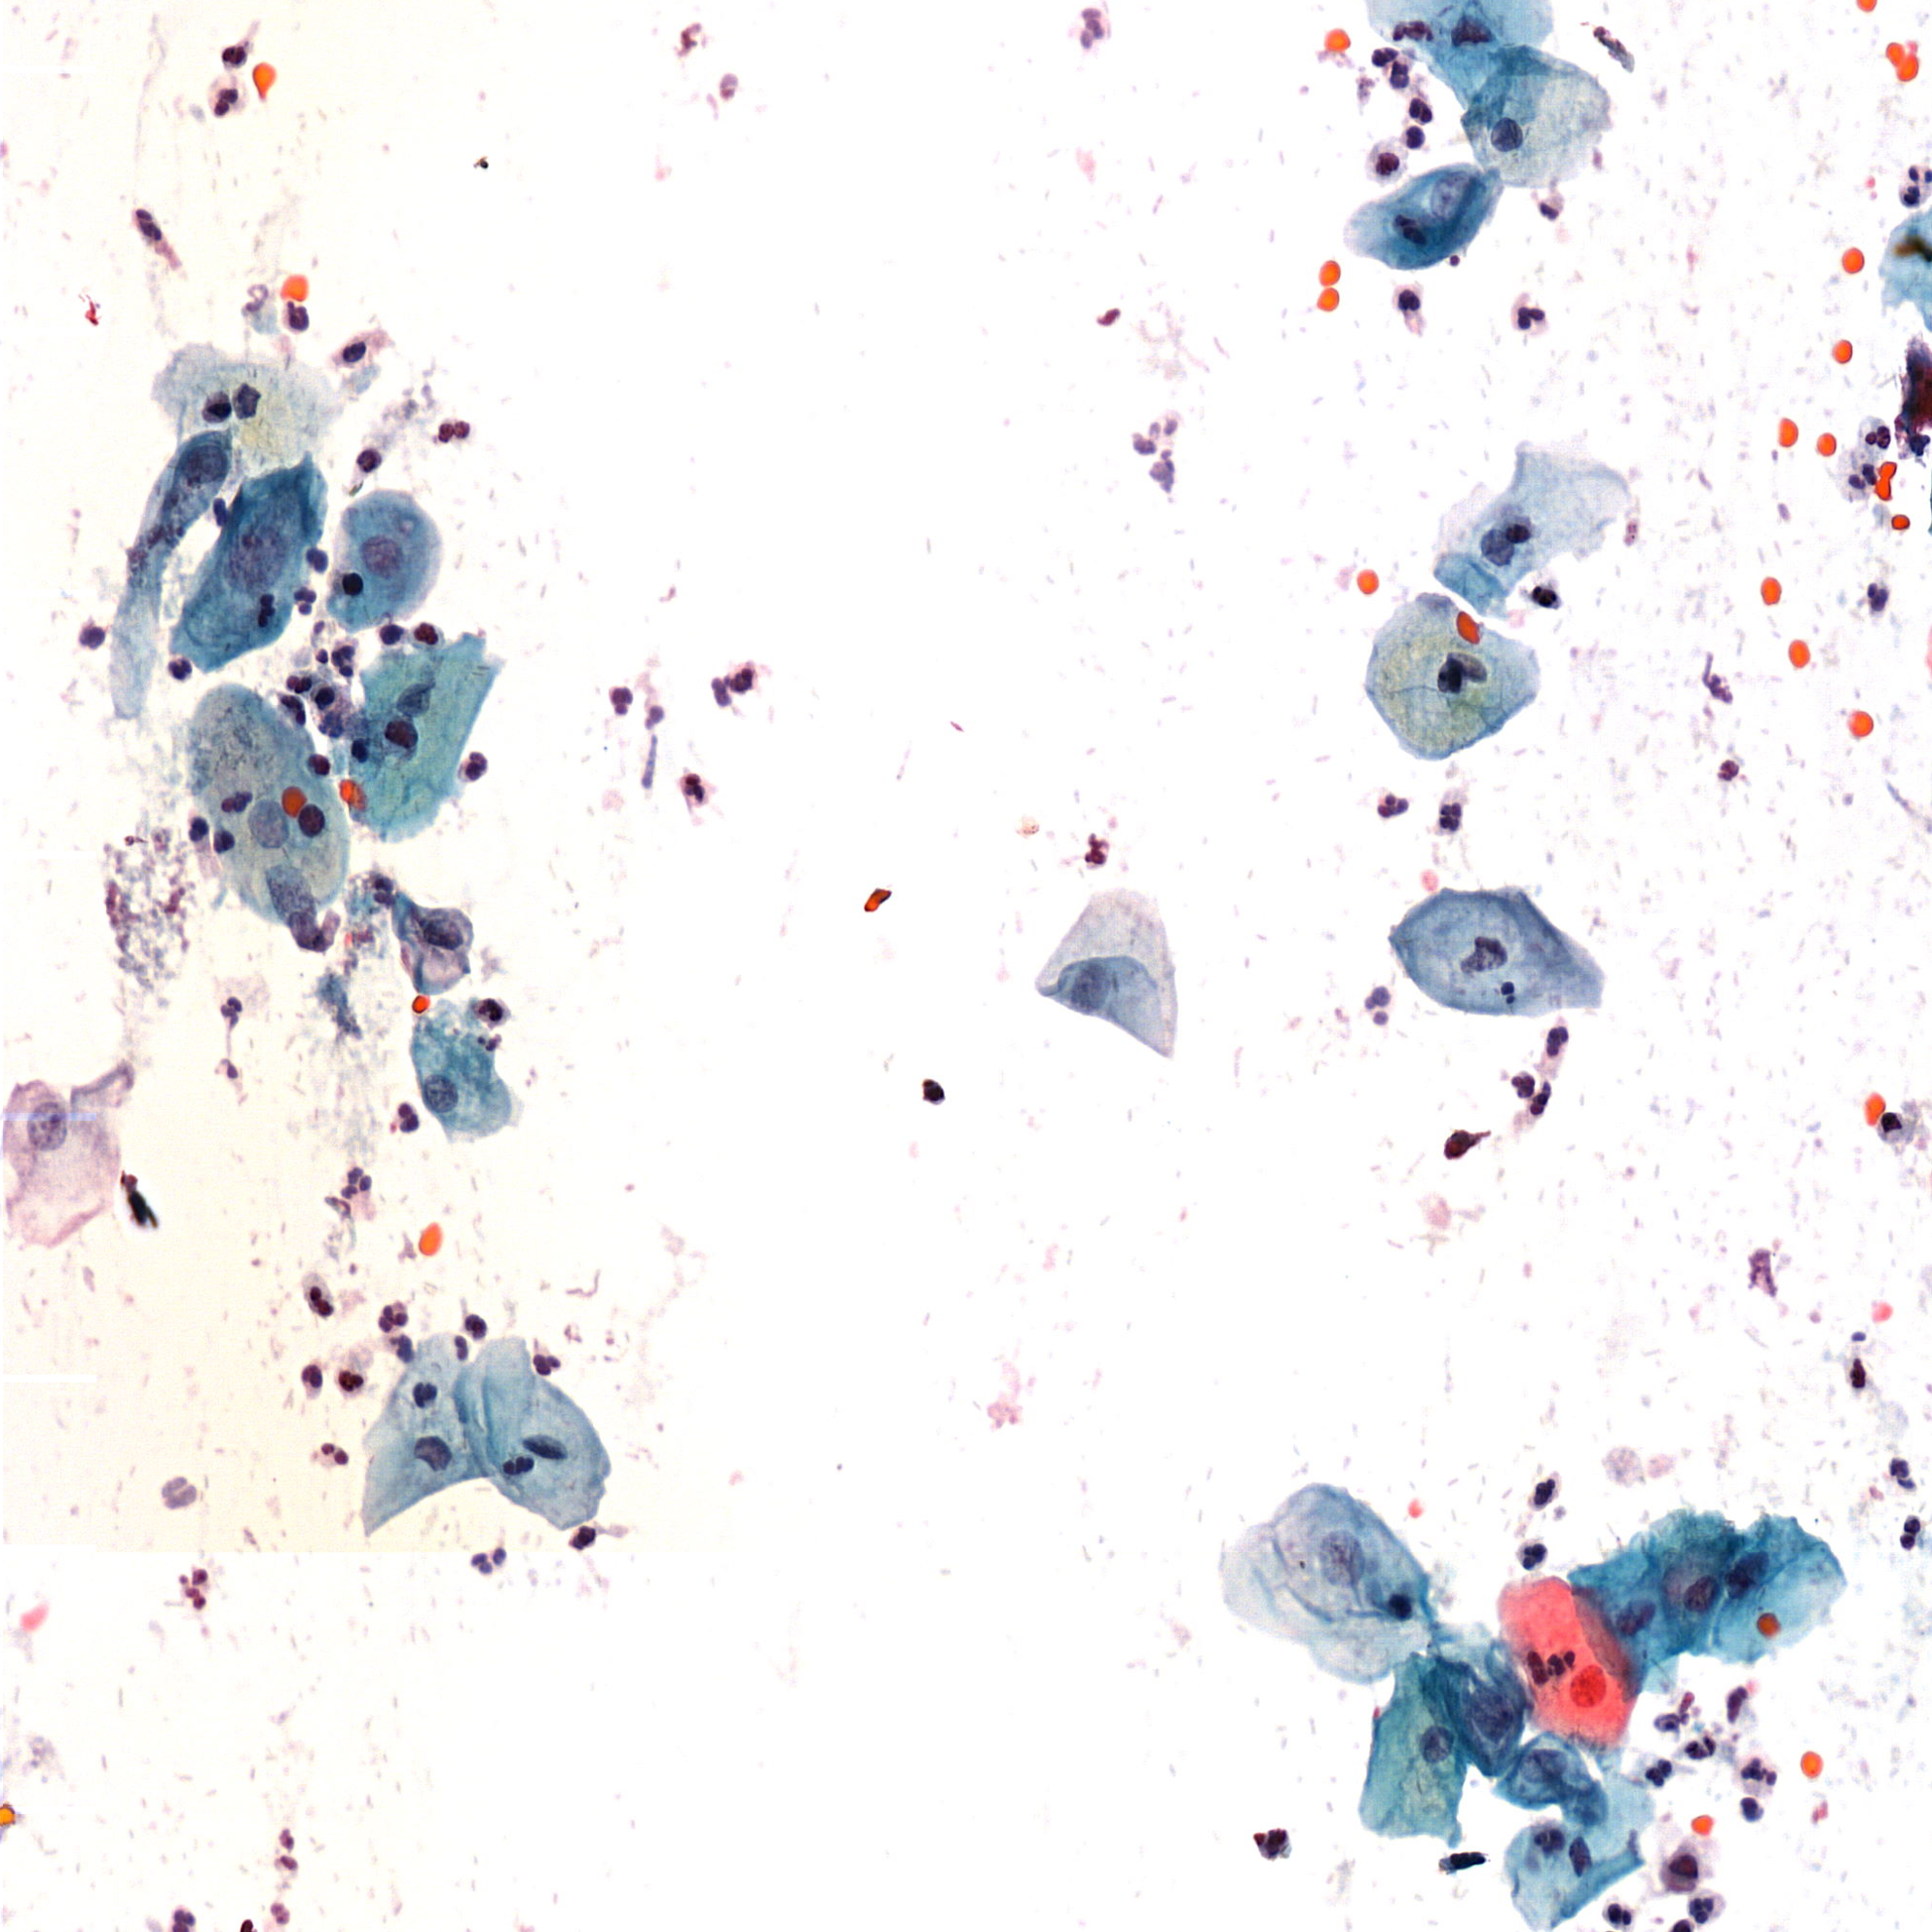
Papanicolaou-stained cervical smear.
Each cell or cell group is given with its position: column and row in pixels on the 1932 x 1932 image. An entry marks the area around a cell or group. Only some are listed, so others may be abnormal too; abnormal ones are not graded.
Abnormal epithelial cells: column 1701, row 1604
Normal, NILM: column 1455, row 678; column 1498, row 953; column 1116, row 976; column 464, row 1081; column 487, row 1435